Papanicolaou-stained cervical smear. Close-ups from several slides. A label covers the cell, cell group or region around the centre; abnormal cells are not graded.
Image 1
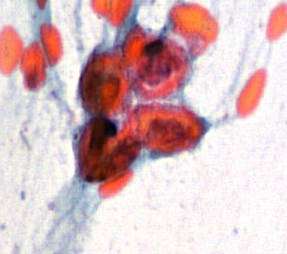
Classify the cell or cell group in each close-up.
Classified as epithelial cell abnormality.
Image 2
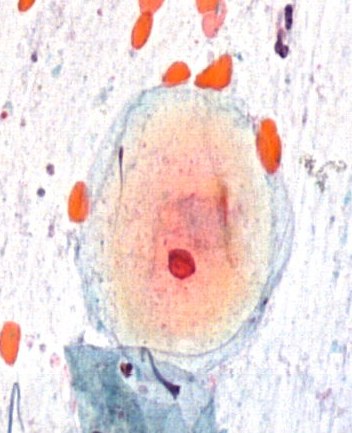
Interpretation: no epithelial abnormality (NILM).
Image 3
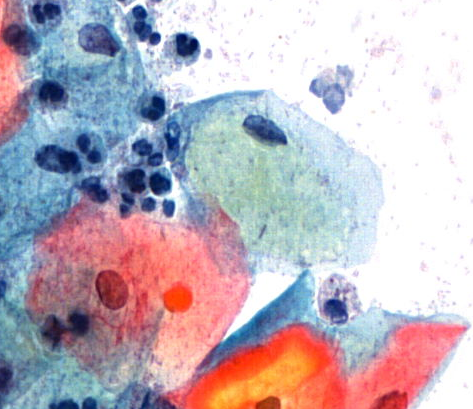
No epithelial abnormality (NILM).
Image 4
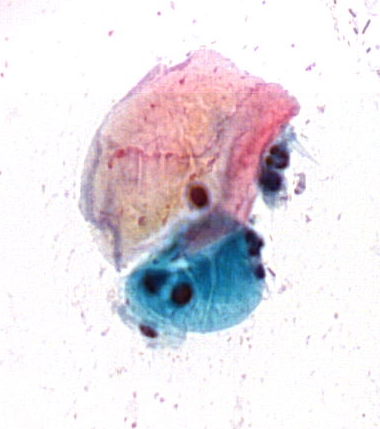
Read as no epithelial abnormality (NILM).
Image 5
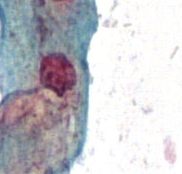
No epithelial abnormality (NILM).
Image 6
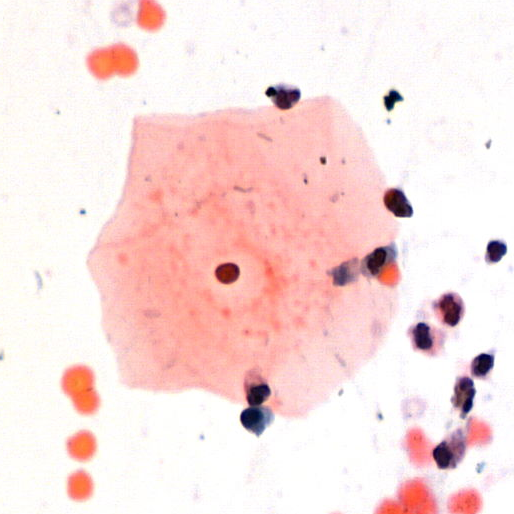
No epithelial abnormality (NILM).